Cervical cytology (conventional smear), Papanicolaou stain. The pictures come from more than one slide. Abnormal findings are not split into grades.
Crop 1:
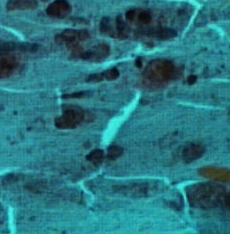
Read as unsuitable for assessment.
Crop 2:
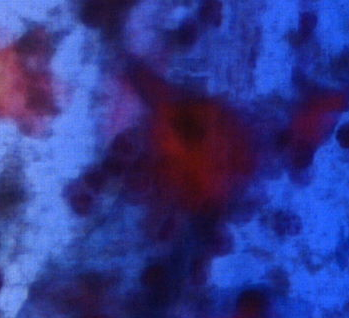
Interpretation: unsuitable for assessment.
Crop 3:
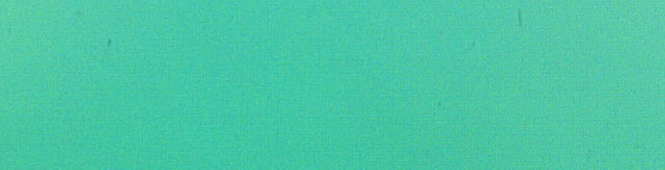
Unsuitable for assessment.
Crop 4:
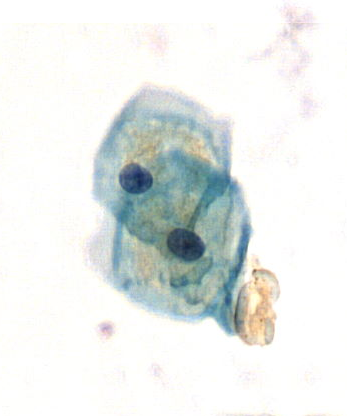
Seen here: negative for intraepithelial lesion or malignancy (NILM).
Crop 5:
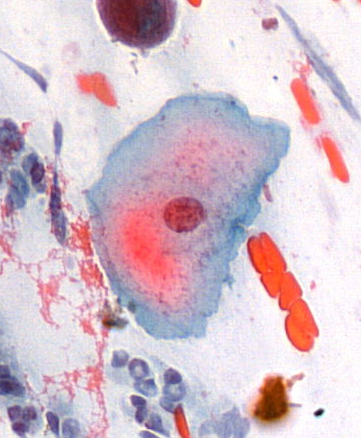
Read as negative for intraepithelial lesion or malignancy (NILM).